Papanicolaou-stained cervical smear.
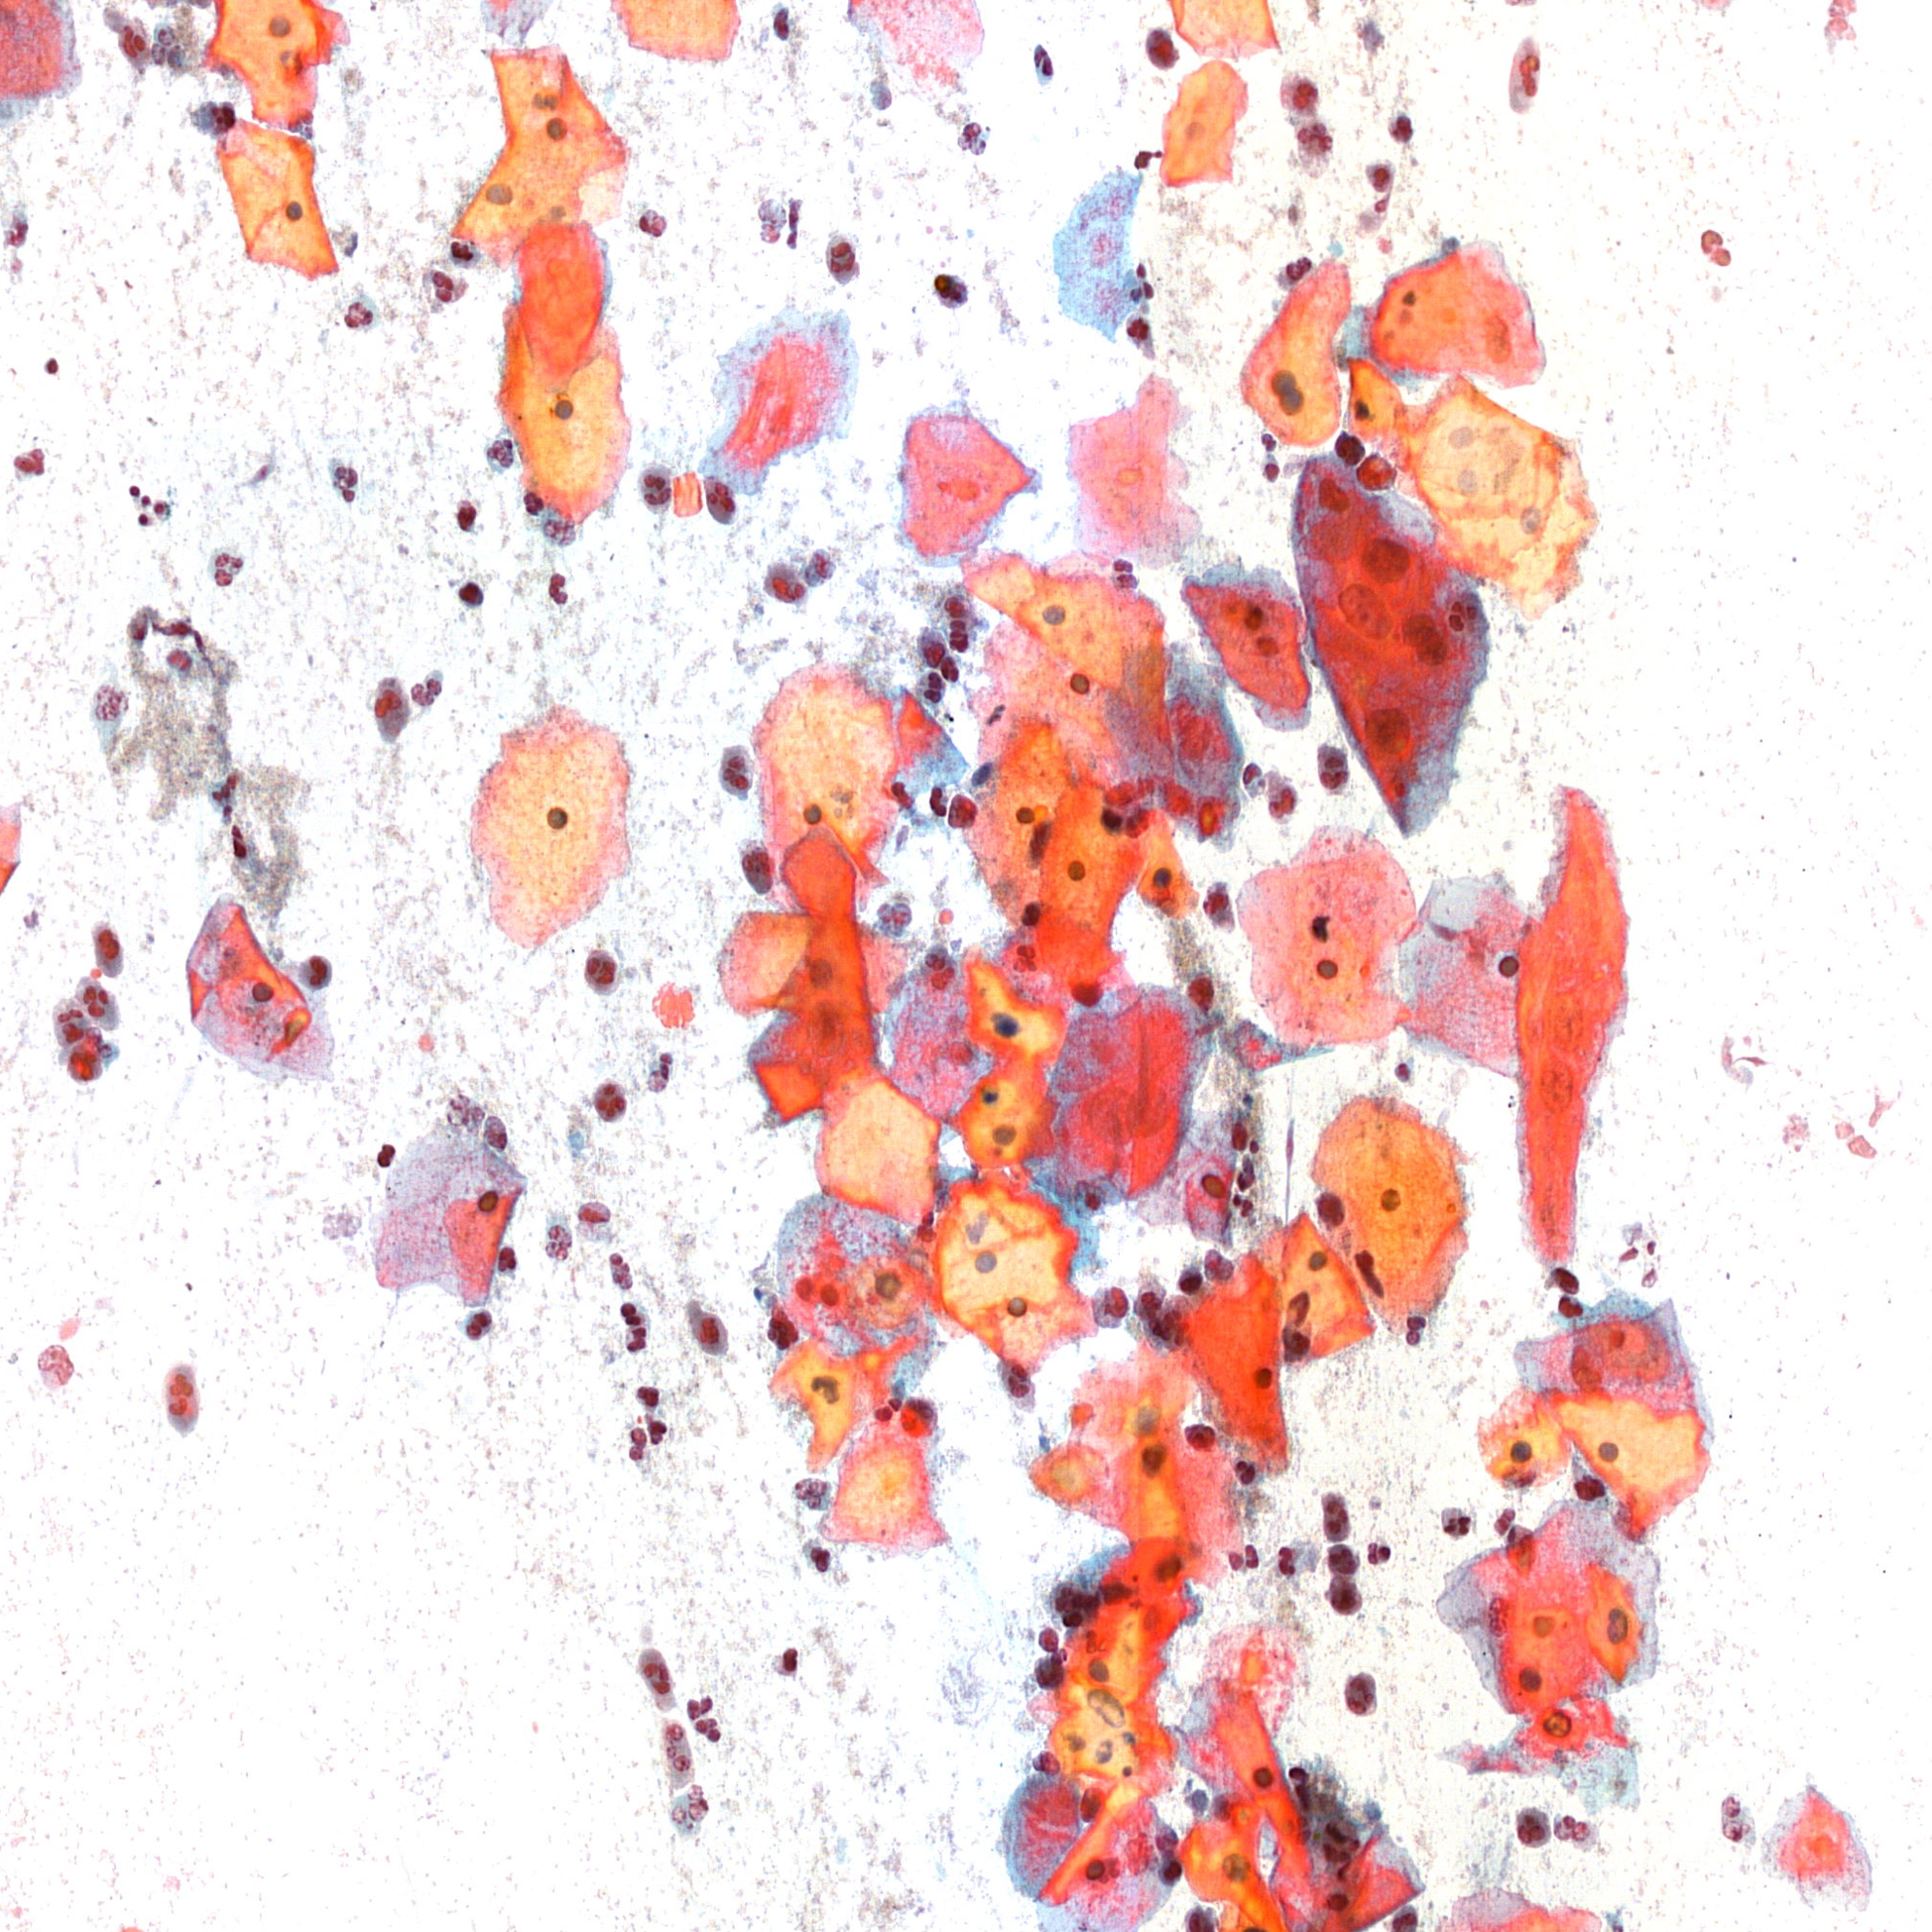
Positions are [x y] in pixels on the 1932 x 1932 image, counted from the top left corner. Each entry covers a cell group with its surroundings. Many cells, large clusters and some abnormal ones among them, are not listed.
Not interpretable at [687 29]
Normal cells (NILM) at [549 316]
Abnormal epithelial cells at [1352 636]
Normal cells (NILM) at [554 815]
Normal cells (NILM) at [256 983]
Normal cells (NILM) at [1394 1215]
Normal cells (NILM) at [1594 1415]
Normal cells (NILM) at [1559 1653]